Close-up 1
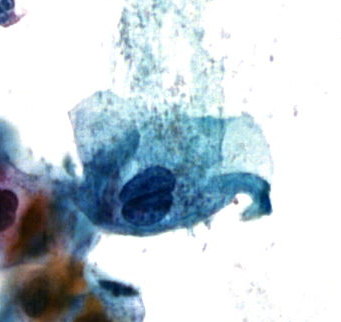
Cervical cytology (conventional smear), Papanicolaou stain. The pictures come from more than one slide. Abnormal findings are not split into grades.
Classified as epithelial cell abnormality.
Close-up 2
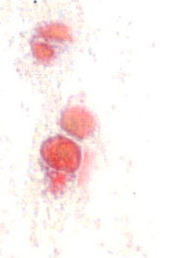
Seen here: not suitable for evaluation.